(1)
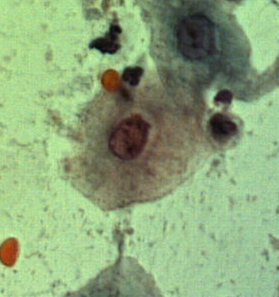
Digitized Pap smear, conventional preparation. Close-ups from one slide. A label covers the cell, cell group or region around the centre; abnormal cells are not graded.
Abnormal epithelial cells.
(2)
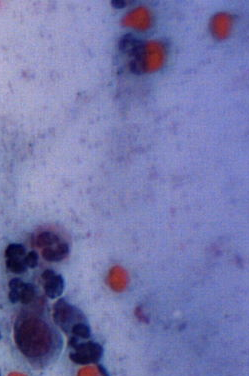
Seen here: not interpretable.
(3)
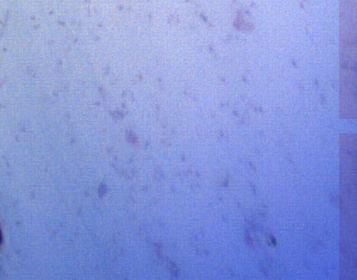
Classified as not interpretable.